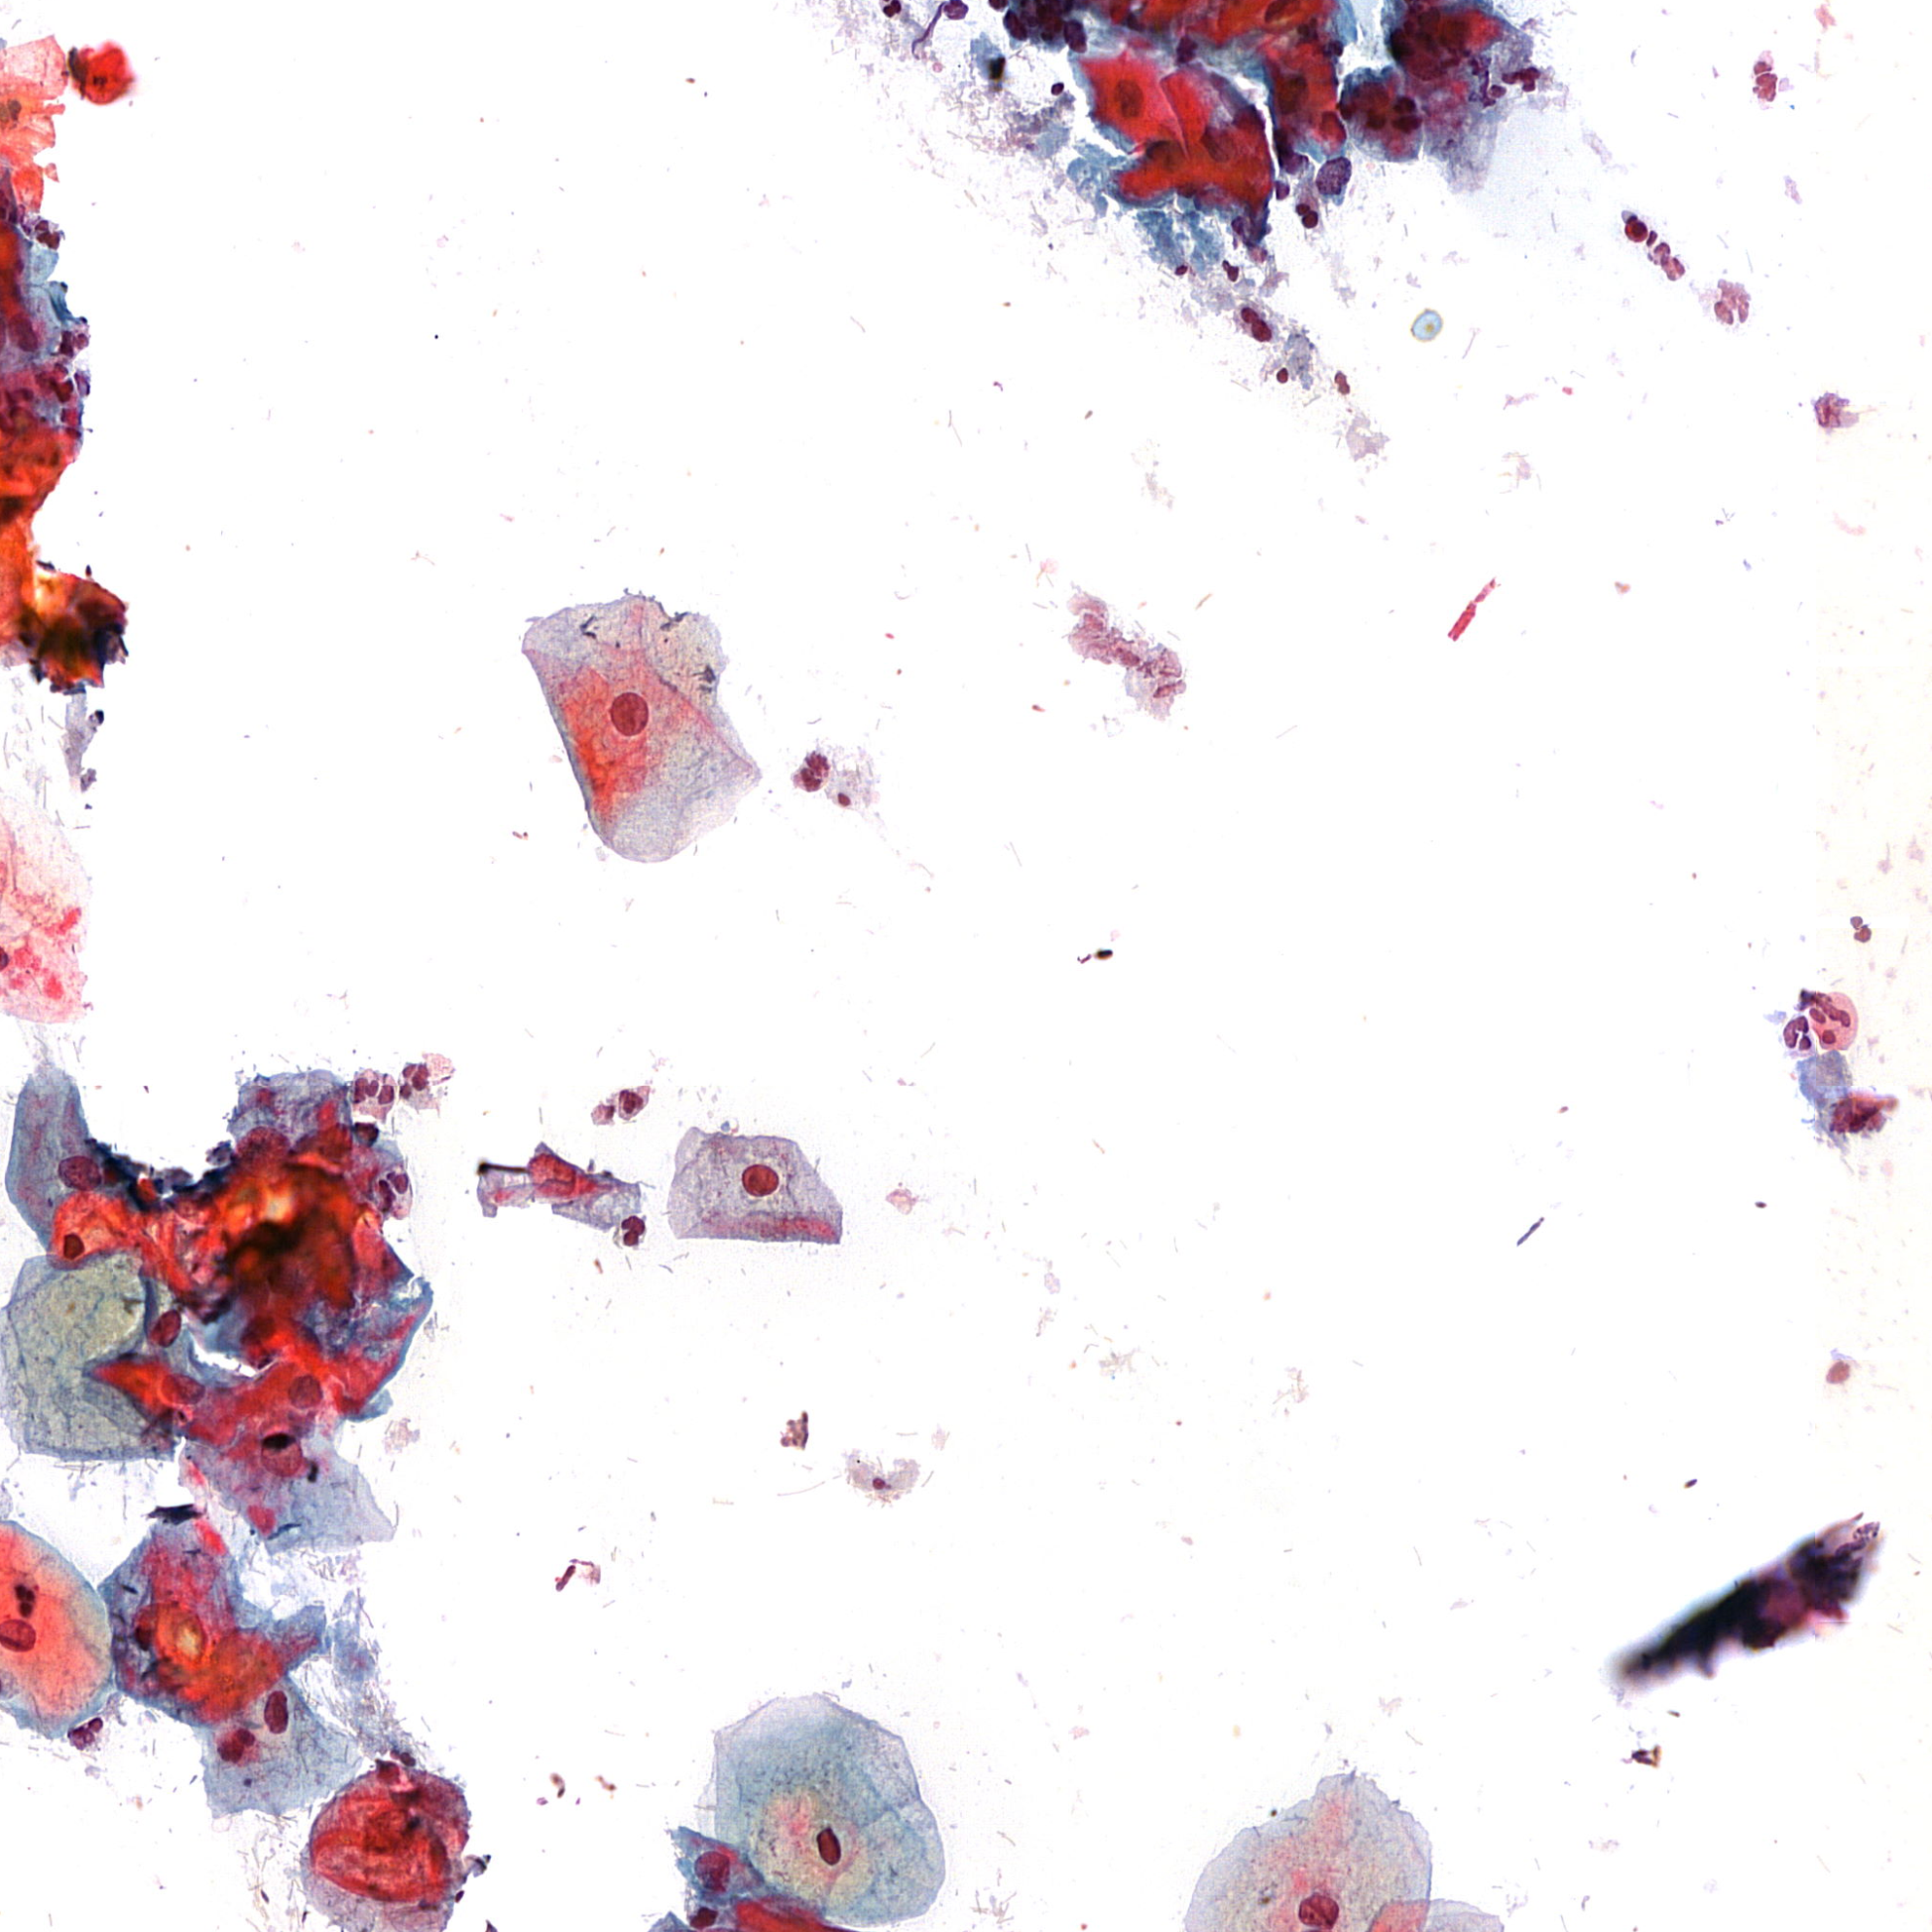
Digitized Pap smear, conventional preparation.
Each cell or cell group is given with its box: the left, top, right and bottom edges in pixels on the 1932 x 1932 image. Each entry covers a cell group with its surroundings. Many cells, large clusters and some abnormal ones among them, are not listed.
- left=437, top=505, right=840, bottom=946: negative for intraepithelial lesion or malignancy (NILM)
- left=219, top=1681, right=555, bottom=1931: abnormal cells (epithelial cell abnormality)